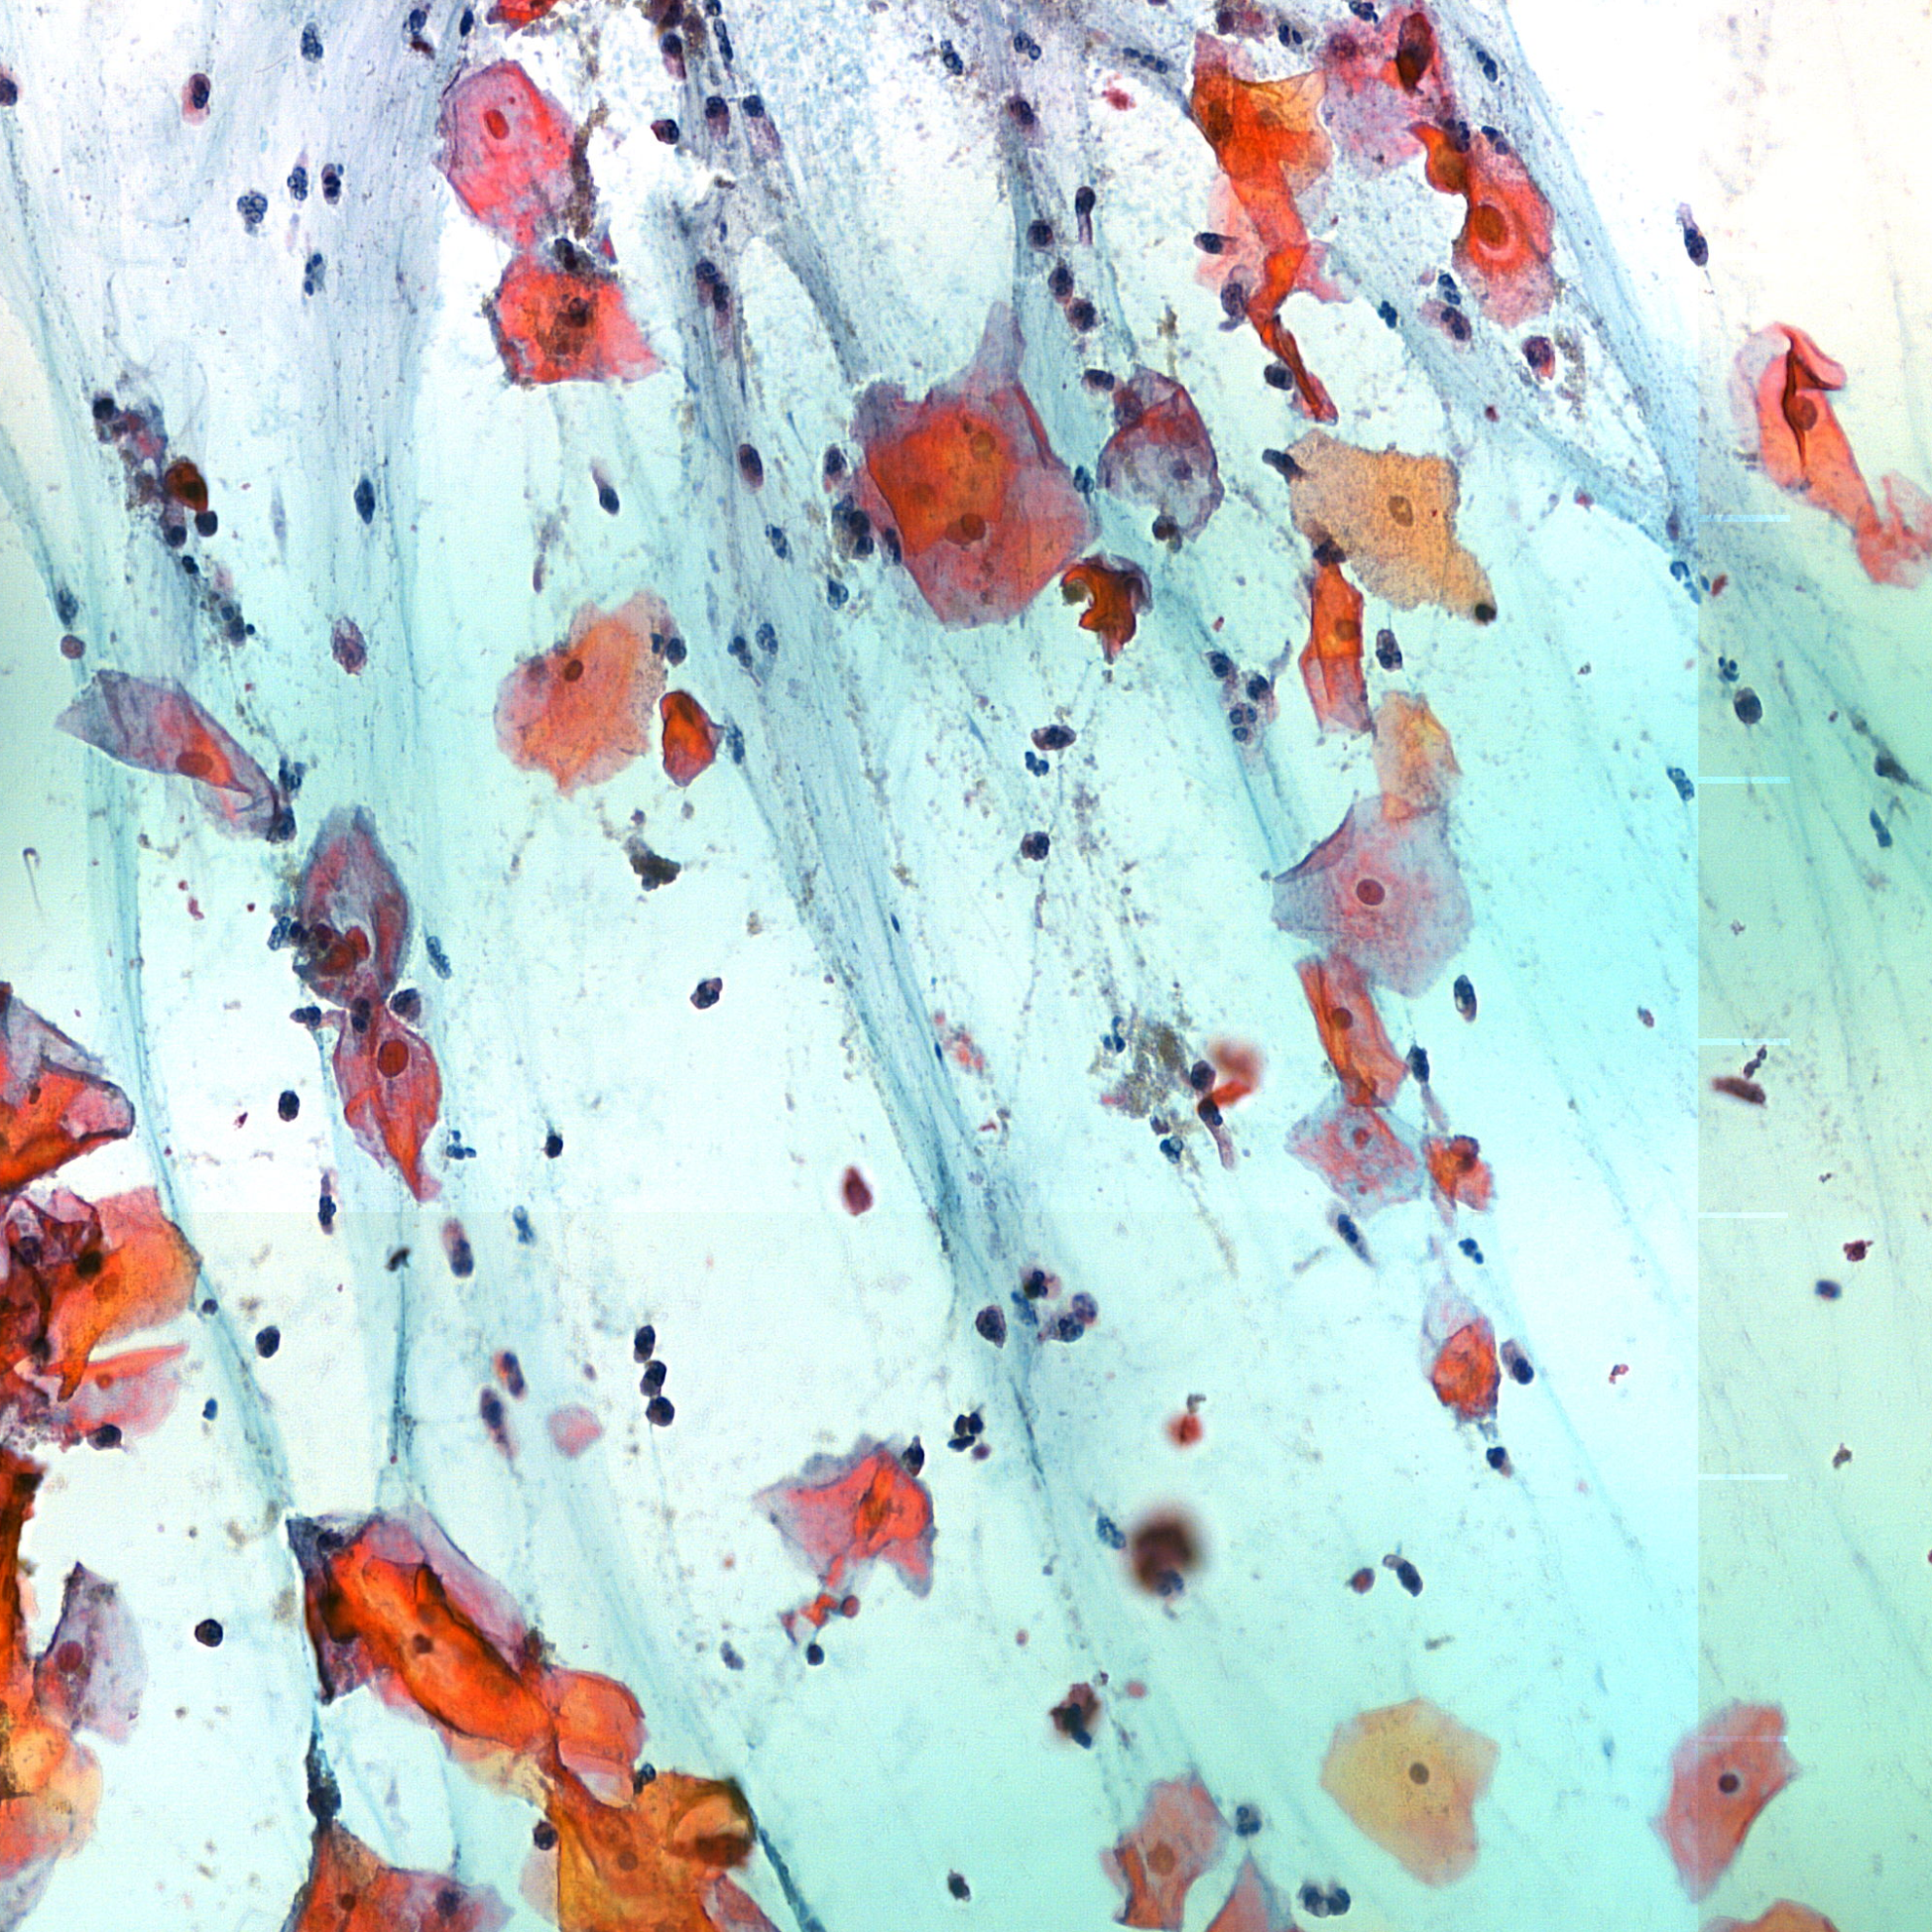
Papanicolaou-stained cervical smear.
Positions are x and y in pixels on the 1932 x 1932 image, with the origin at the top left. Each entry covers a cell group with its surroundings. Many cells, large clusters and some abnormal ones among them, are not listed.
No epithelial abnormality (NILM): x=1153, y=456; x=1374, y=512; x=177, y=724; x=1357, y=908; x=66, y=1653